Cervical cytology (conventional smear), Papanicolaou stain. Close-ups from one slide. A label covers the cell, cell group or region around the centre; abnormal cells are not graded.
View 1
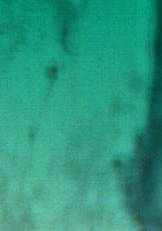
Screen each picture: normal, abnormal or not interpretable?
Classified as not suitable for evaluation.
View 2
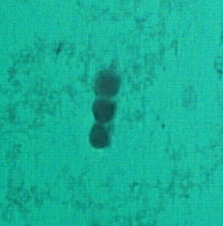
Interpretation: not suitable for evaluation.
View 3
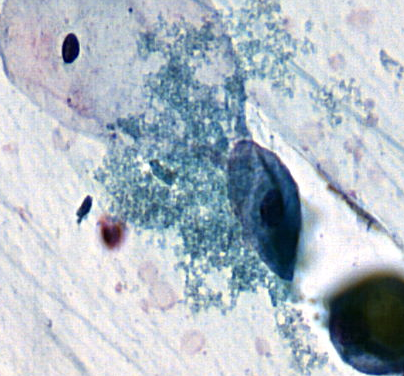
Not suitable for evaluation.
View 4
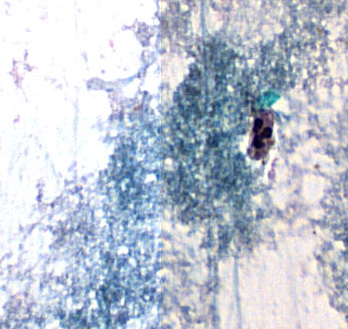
Not suitable for evaluation.
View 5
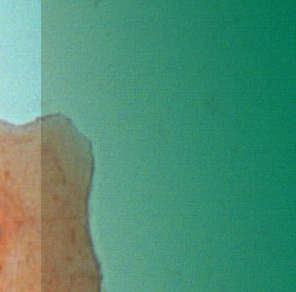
Not suitable for evaluation.